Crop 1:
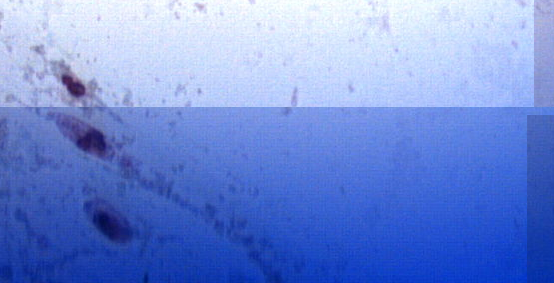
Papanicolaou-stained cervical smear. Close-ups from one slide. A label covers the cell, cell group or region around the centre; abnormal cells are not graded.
Read as unsuitable for assessment.
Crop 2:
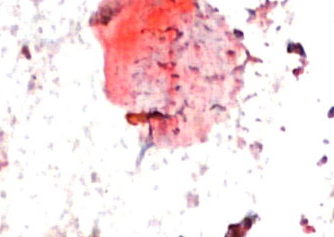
Read as unsuitable for assessment.
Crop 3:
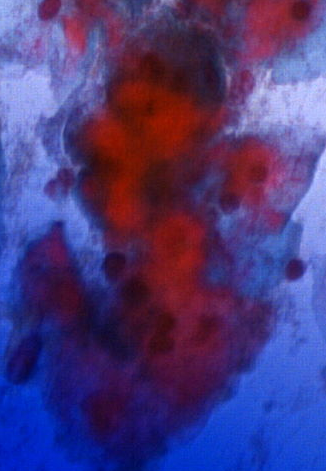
Classified as unsuitable for assessment.